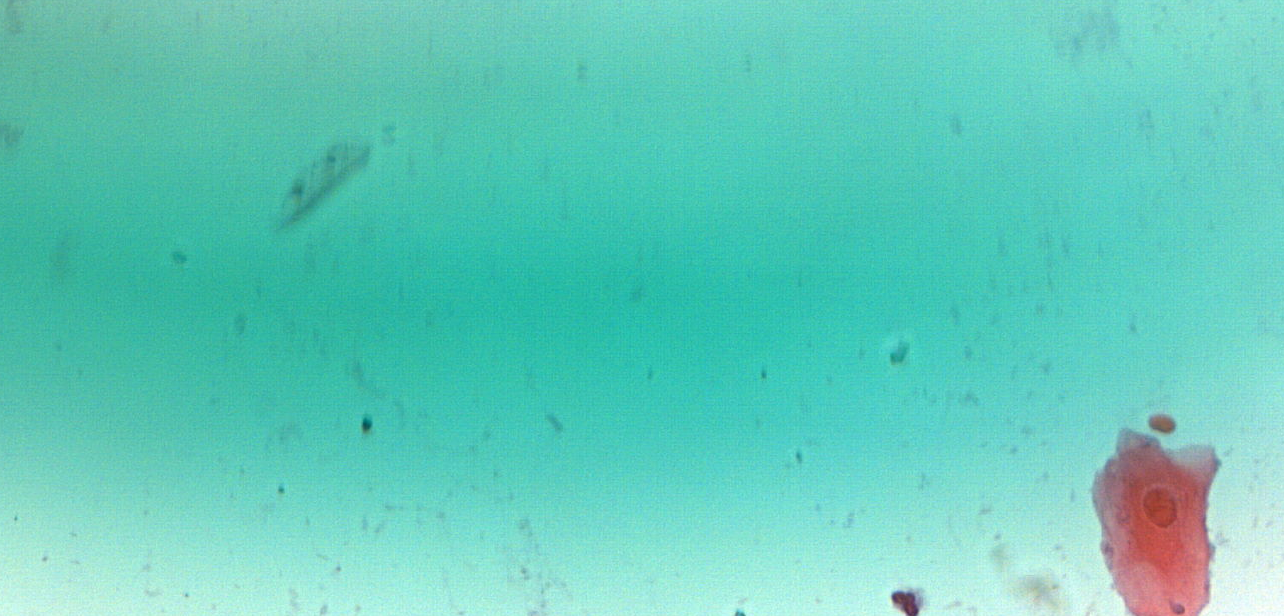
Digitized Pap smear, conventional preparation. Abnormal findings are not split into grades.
{"screening_result": "not interpretable"}